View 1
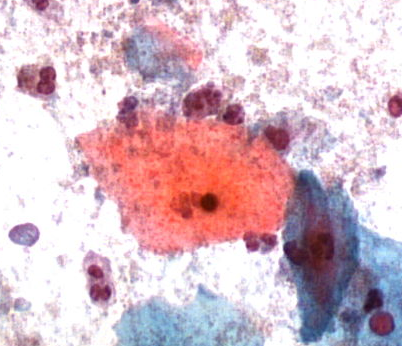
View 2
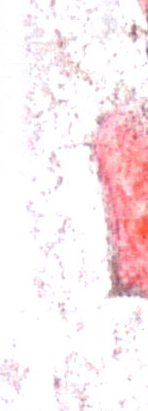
Conventional Pap smear, Papanicolaou stain, scanned with a 20x objective.
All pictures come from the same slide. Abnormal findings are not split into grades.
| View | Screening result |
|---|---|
| 1 | normal cells (NILM) |
| 2 | unsuitable for assessment |